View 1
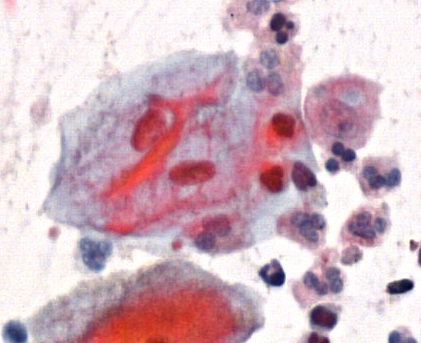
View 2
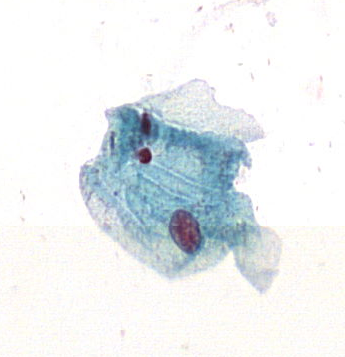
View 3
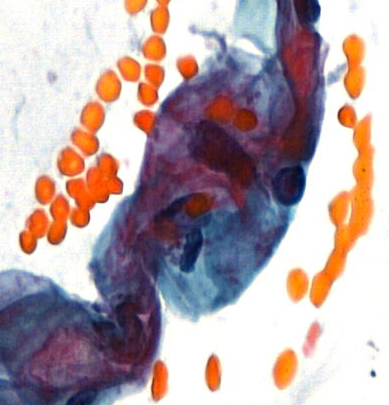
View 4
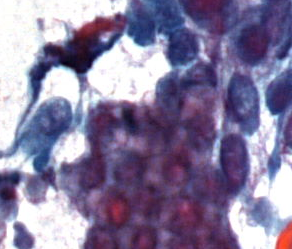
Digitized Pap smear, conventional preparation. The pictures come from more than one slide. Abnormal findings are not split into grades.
View 1: abnormal epithelial cells
View 2: normal cells (NILM)
View 3: abnormal epithelial cells
View 4: abnormal epithelial cells